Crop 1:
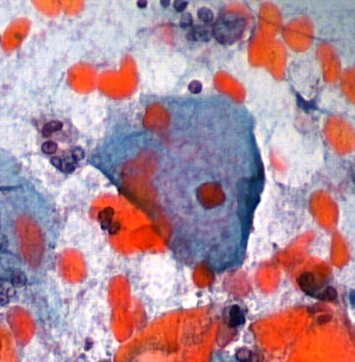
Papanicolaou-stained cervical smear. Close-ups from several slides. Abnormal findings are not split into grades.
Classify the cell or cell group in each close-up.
Classified as normal, NILM.
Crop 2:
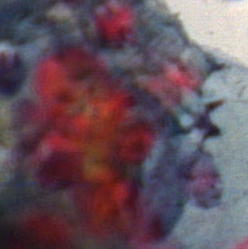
Seen here: unsuitable for assessment.
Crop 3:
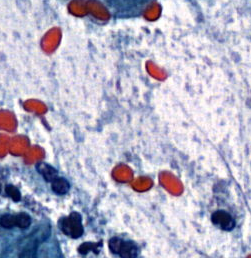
Seen here: unsuitable for assessment.
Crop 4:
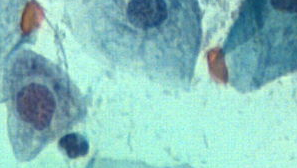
Interpretation: abnormal epithelial cells.
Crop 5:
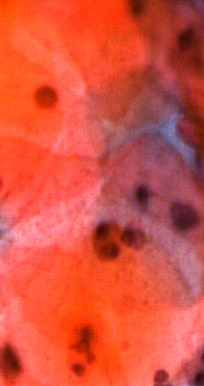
Unsuitable for assessment.